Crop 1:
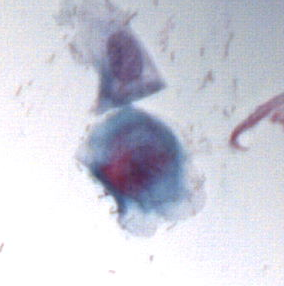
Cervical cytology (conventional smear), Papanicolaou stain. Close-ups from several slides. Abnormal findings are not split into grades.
Not suitable for evaluation.
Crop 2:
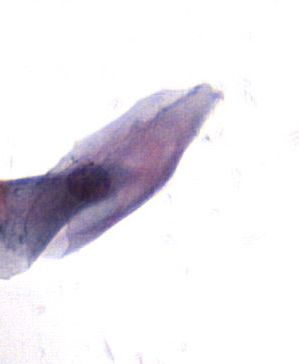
Interpretation: negative for intraepithelial lesion or malignancy (NILM).
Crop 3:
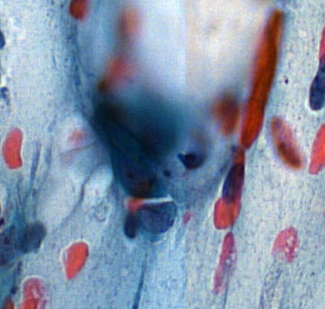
Seen here: not suitable for evaluation.
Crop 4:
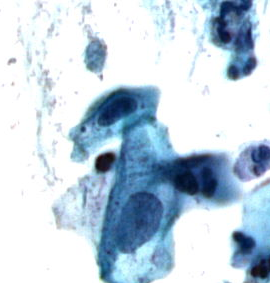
Interpretation: abnormal epithelial cells.
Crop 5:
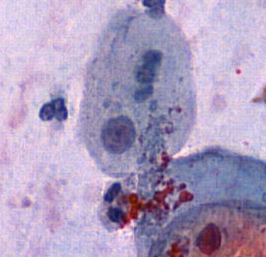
Interpretation: negative for intraepithelial lesion or malignancy (NILM).